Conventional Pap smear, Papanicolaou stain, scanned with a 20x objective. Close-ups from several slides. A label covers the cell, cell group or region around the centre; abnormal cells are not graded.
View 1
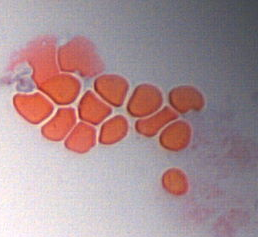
Read as unsuitable for assessment.
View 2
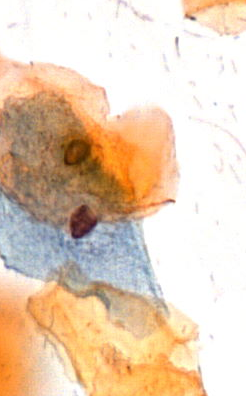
Classified as normal, NILM.
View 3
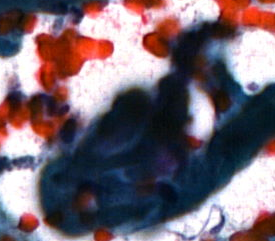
Read as unsuitable for assessment.
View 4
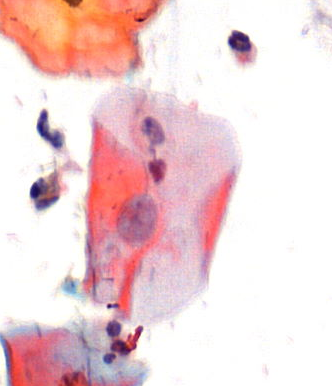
Seen here: normal, NILM.